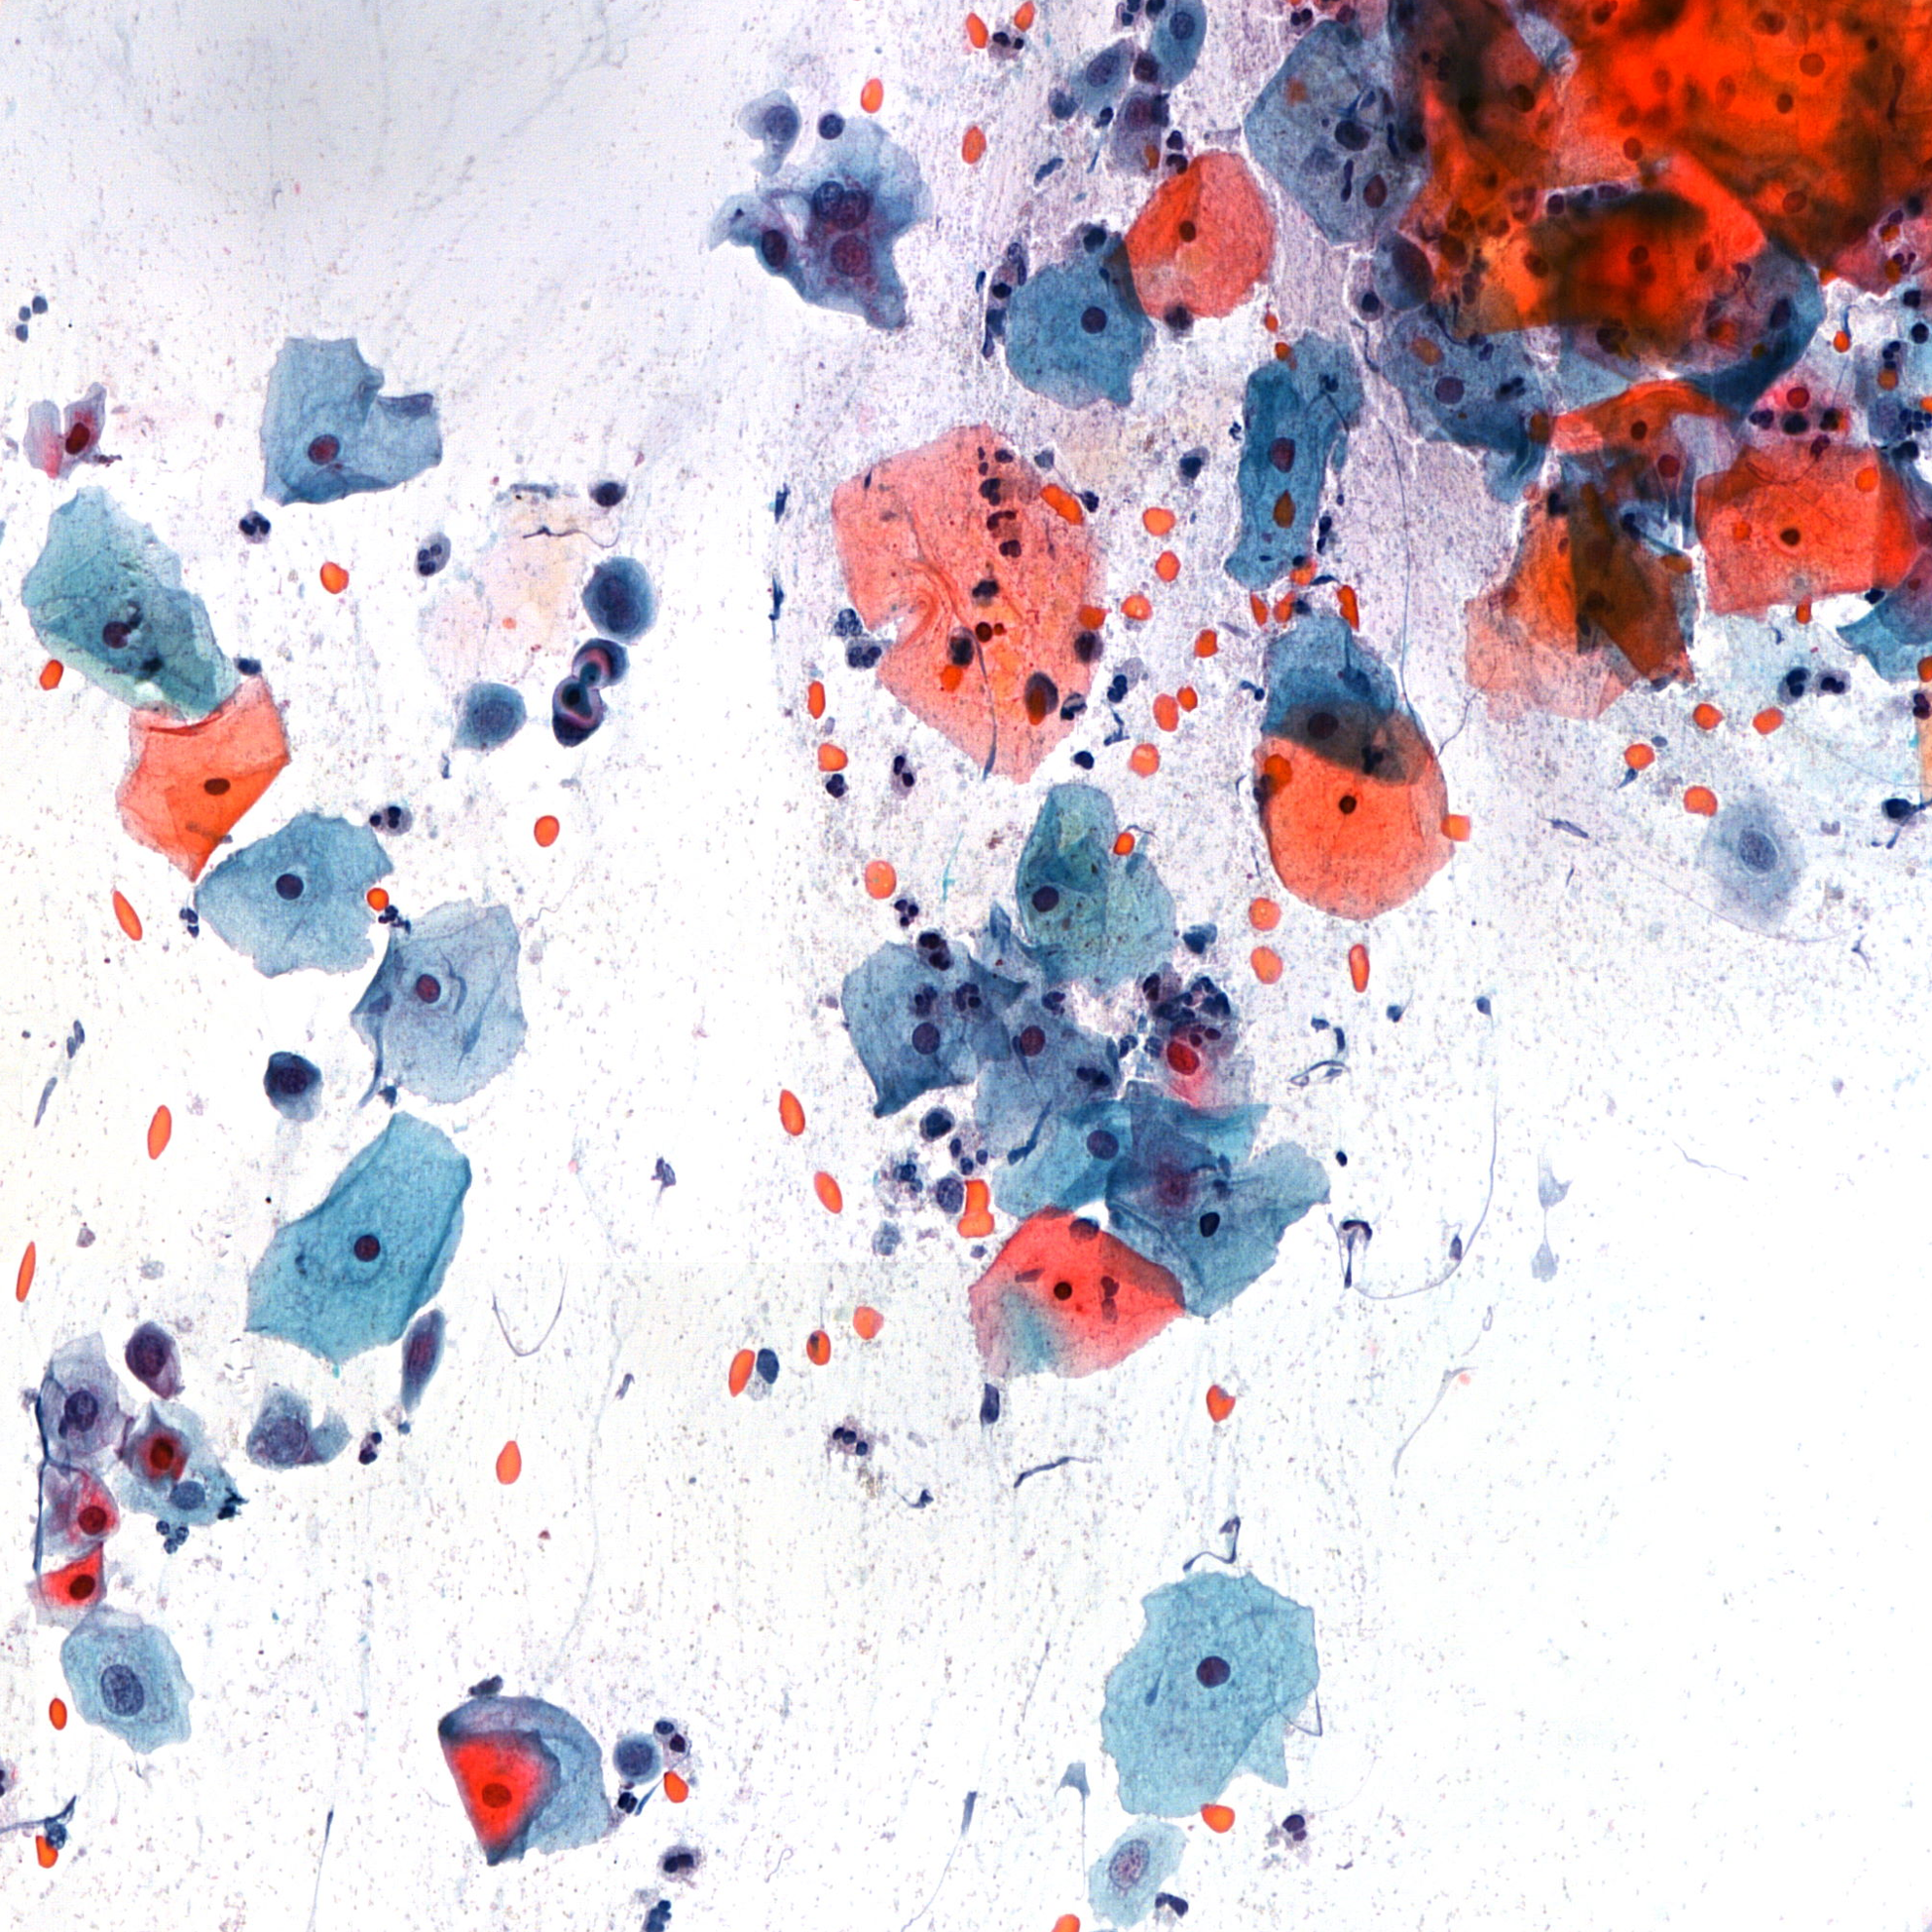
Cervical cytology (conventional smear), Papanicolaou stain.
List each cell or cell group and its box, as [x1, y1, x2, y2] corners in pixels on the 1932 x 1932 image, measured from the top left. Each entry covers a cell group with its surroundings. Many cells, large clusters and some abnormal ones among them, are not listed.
1. Normal cells (NILM): [1165, 0, 1521, 320]
2. Abnormal cells (epithelial cell abnormality): [647, 33, 1020, 407]
3. Normal cells (NILM): [1170, 520, 1528, 896]
4. Abnormal cells (epithelial cell abnormality): [0, 1516, 286, 1840]
5. Normal cells (NILM): [355, 1601, 708, 1932]